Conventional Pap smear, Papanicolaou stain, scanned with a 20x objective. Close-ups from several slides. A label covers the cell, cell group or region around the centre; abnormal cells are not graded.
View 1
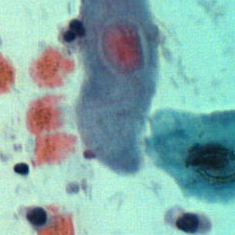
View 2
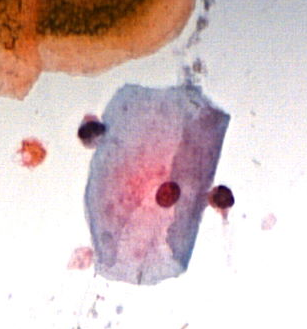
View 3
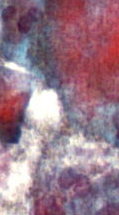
View 1: normal, NILM
View 2: normal, NILM
View 3: unsuitable for assessment